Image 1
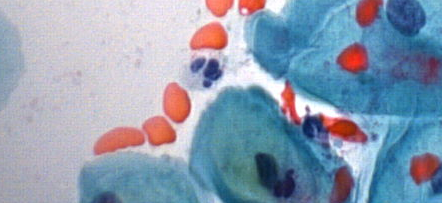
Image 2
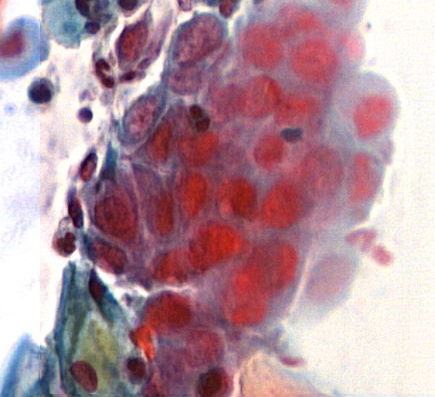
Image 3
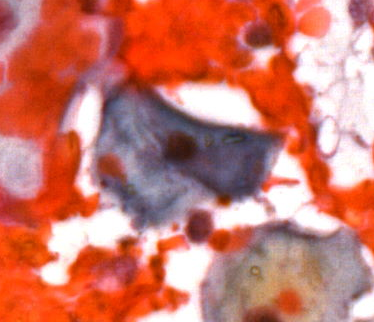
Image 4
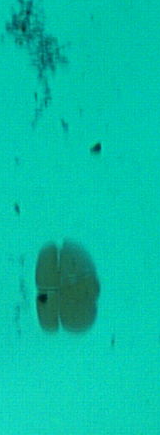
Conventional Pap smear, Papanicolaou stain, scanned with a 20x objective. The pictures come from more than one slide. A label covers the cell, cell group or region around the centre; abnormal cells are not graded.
Image 1: normal, NILM
Image 2: abnormal epithelial cells
Image 3: not suitable for evaluation
Image 4: not suitable for evaluation